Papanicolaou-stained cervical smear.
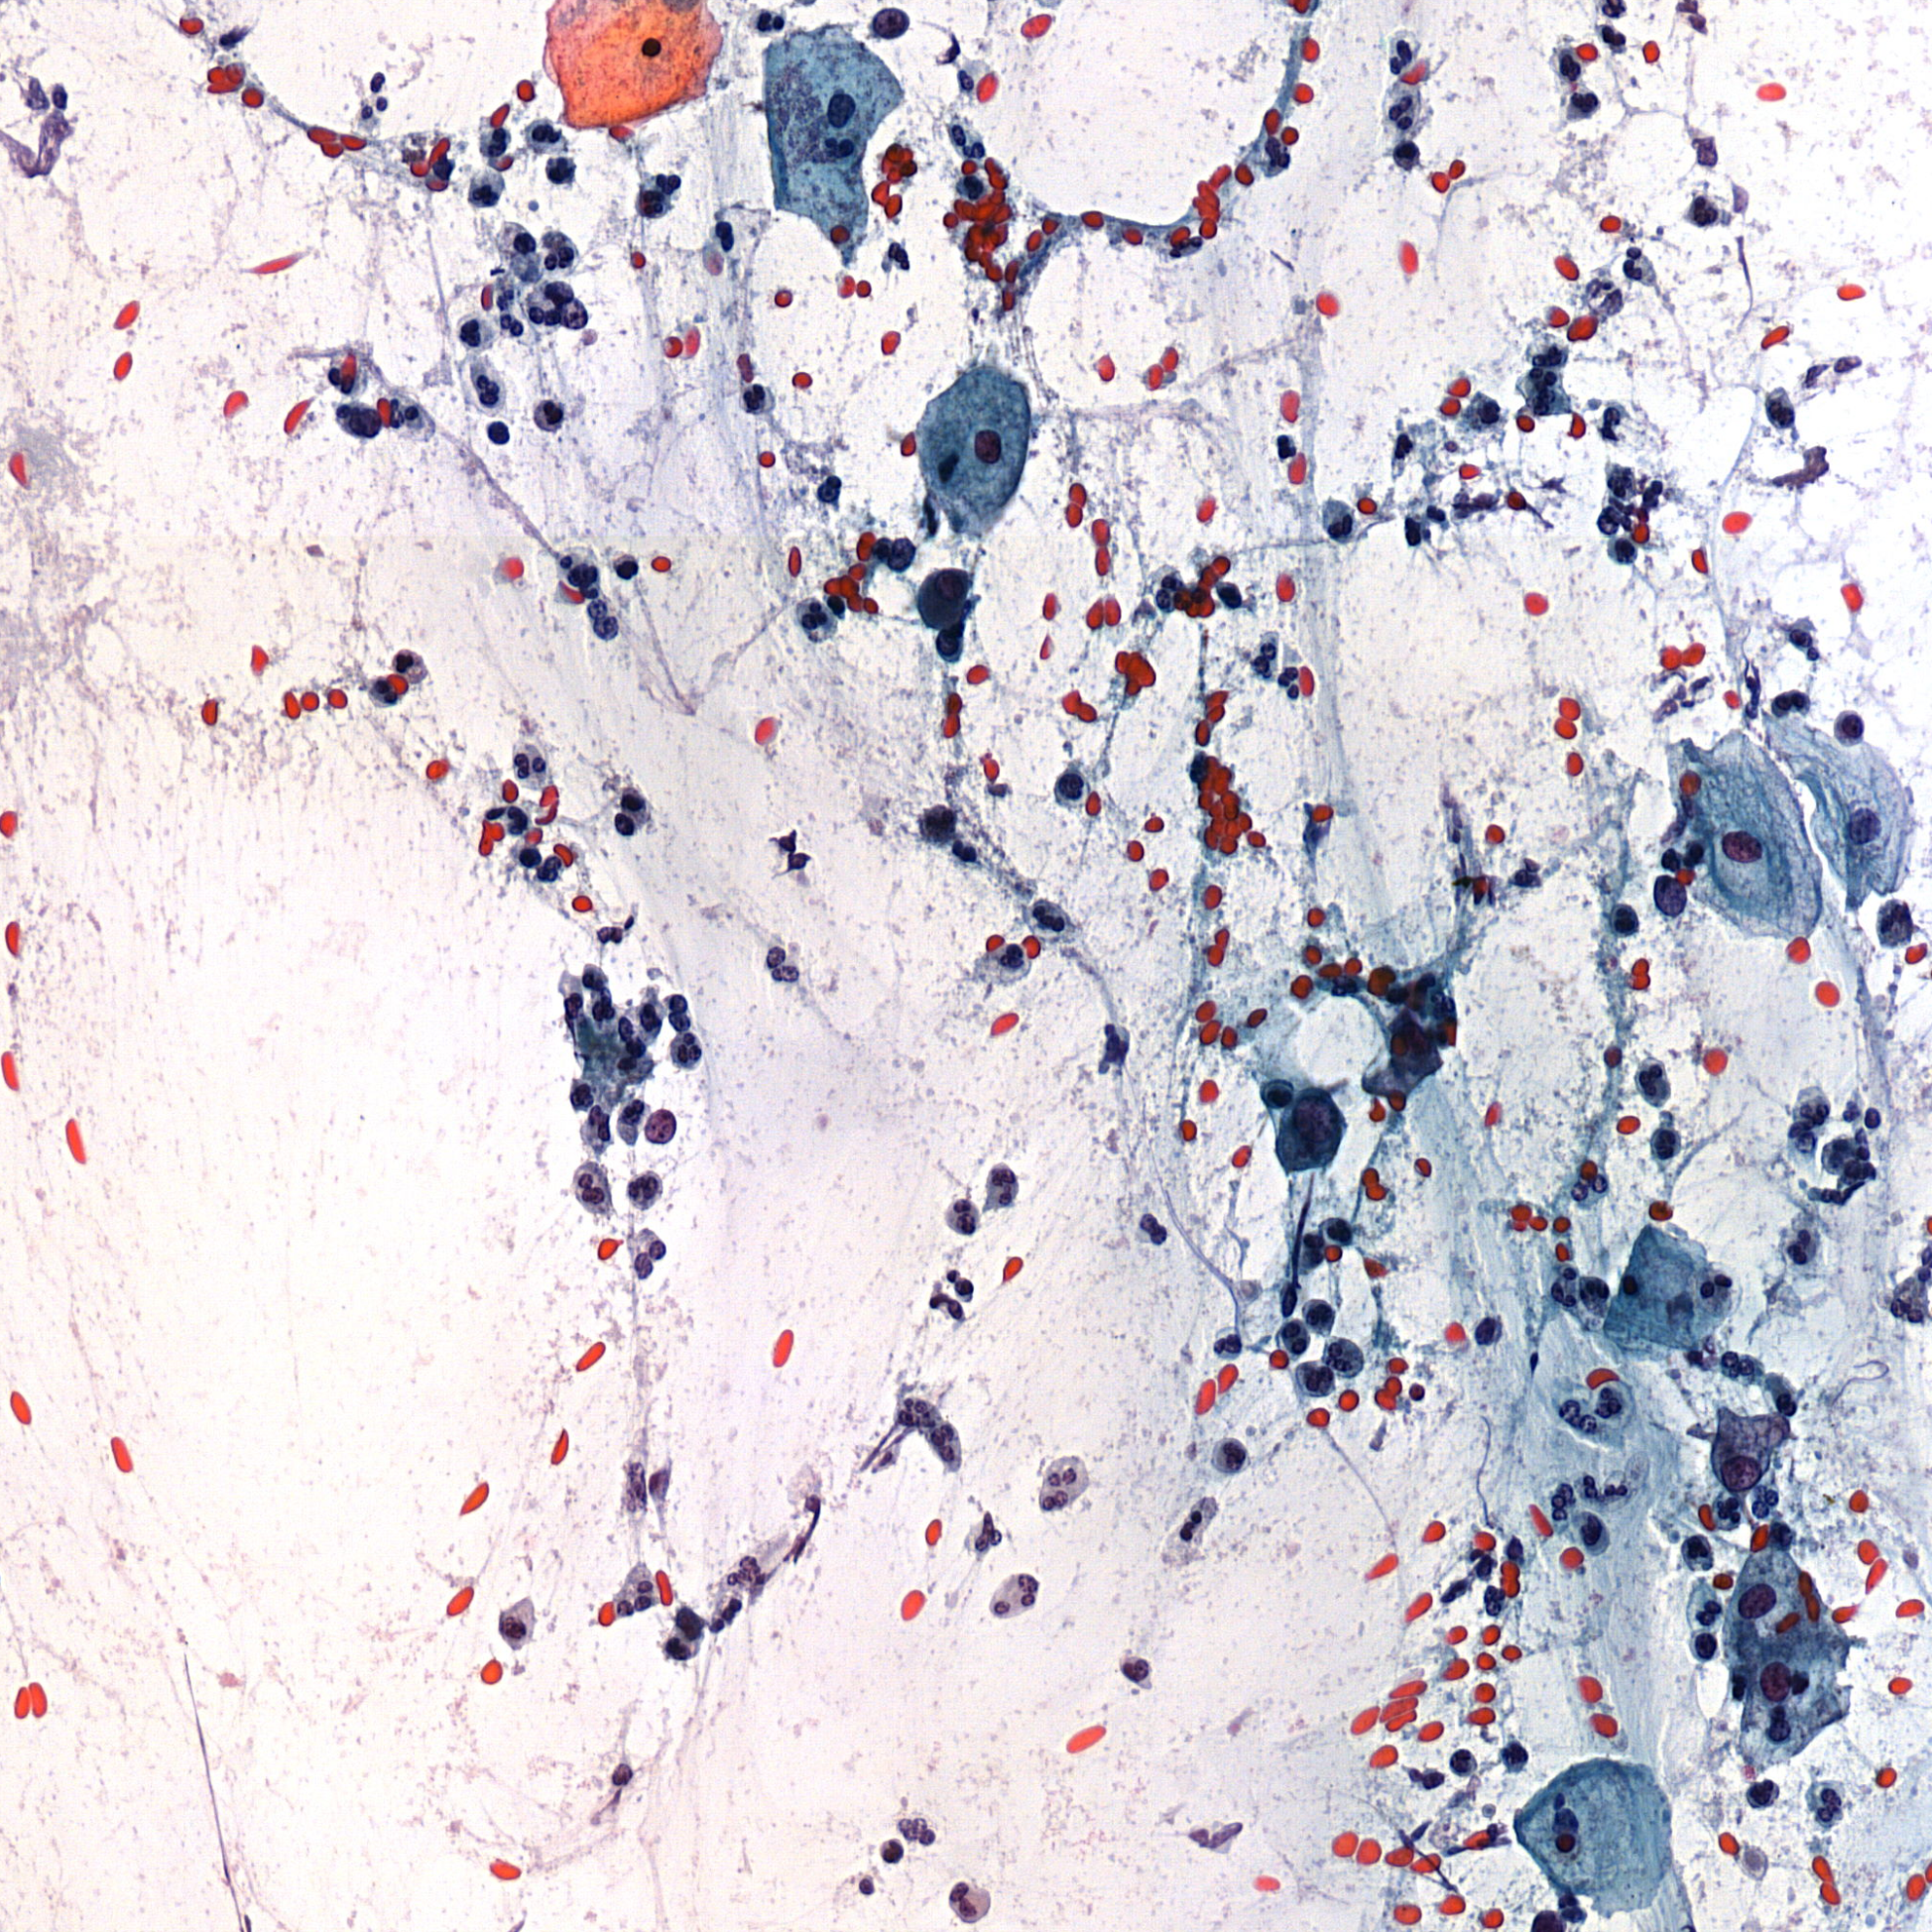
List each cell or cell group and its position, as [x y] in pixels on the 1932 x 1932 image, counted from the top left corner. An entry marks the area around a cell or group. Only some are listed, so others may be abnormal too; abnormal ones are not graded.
1. Normal cells (NILM): [641 75]
2. Normal cells (NILM): [835 170]
3. Normal cells (NILM): [972 453]
4. Abnormal cells (epithelial cell abnormality): [1762 827]
5. Not interpretable: [613 1052]
6. Not interpretable: [1668 1291]
7. Abnormal cells (epithelial cell abnormality): [1789 1652]
8. Normal cells (NILM): [1596 1839]